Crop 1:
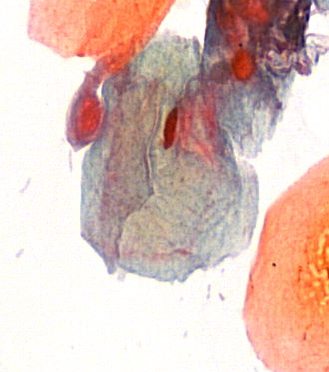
Cervical cytology (conventional smear), Papanicolaou stain.
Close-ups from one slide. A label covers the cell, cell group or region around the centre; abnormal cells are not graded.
Seen here: unsuitable for assessment.
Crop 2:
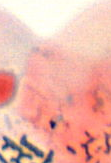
Interpretation: unsuitable for assessment.